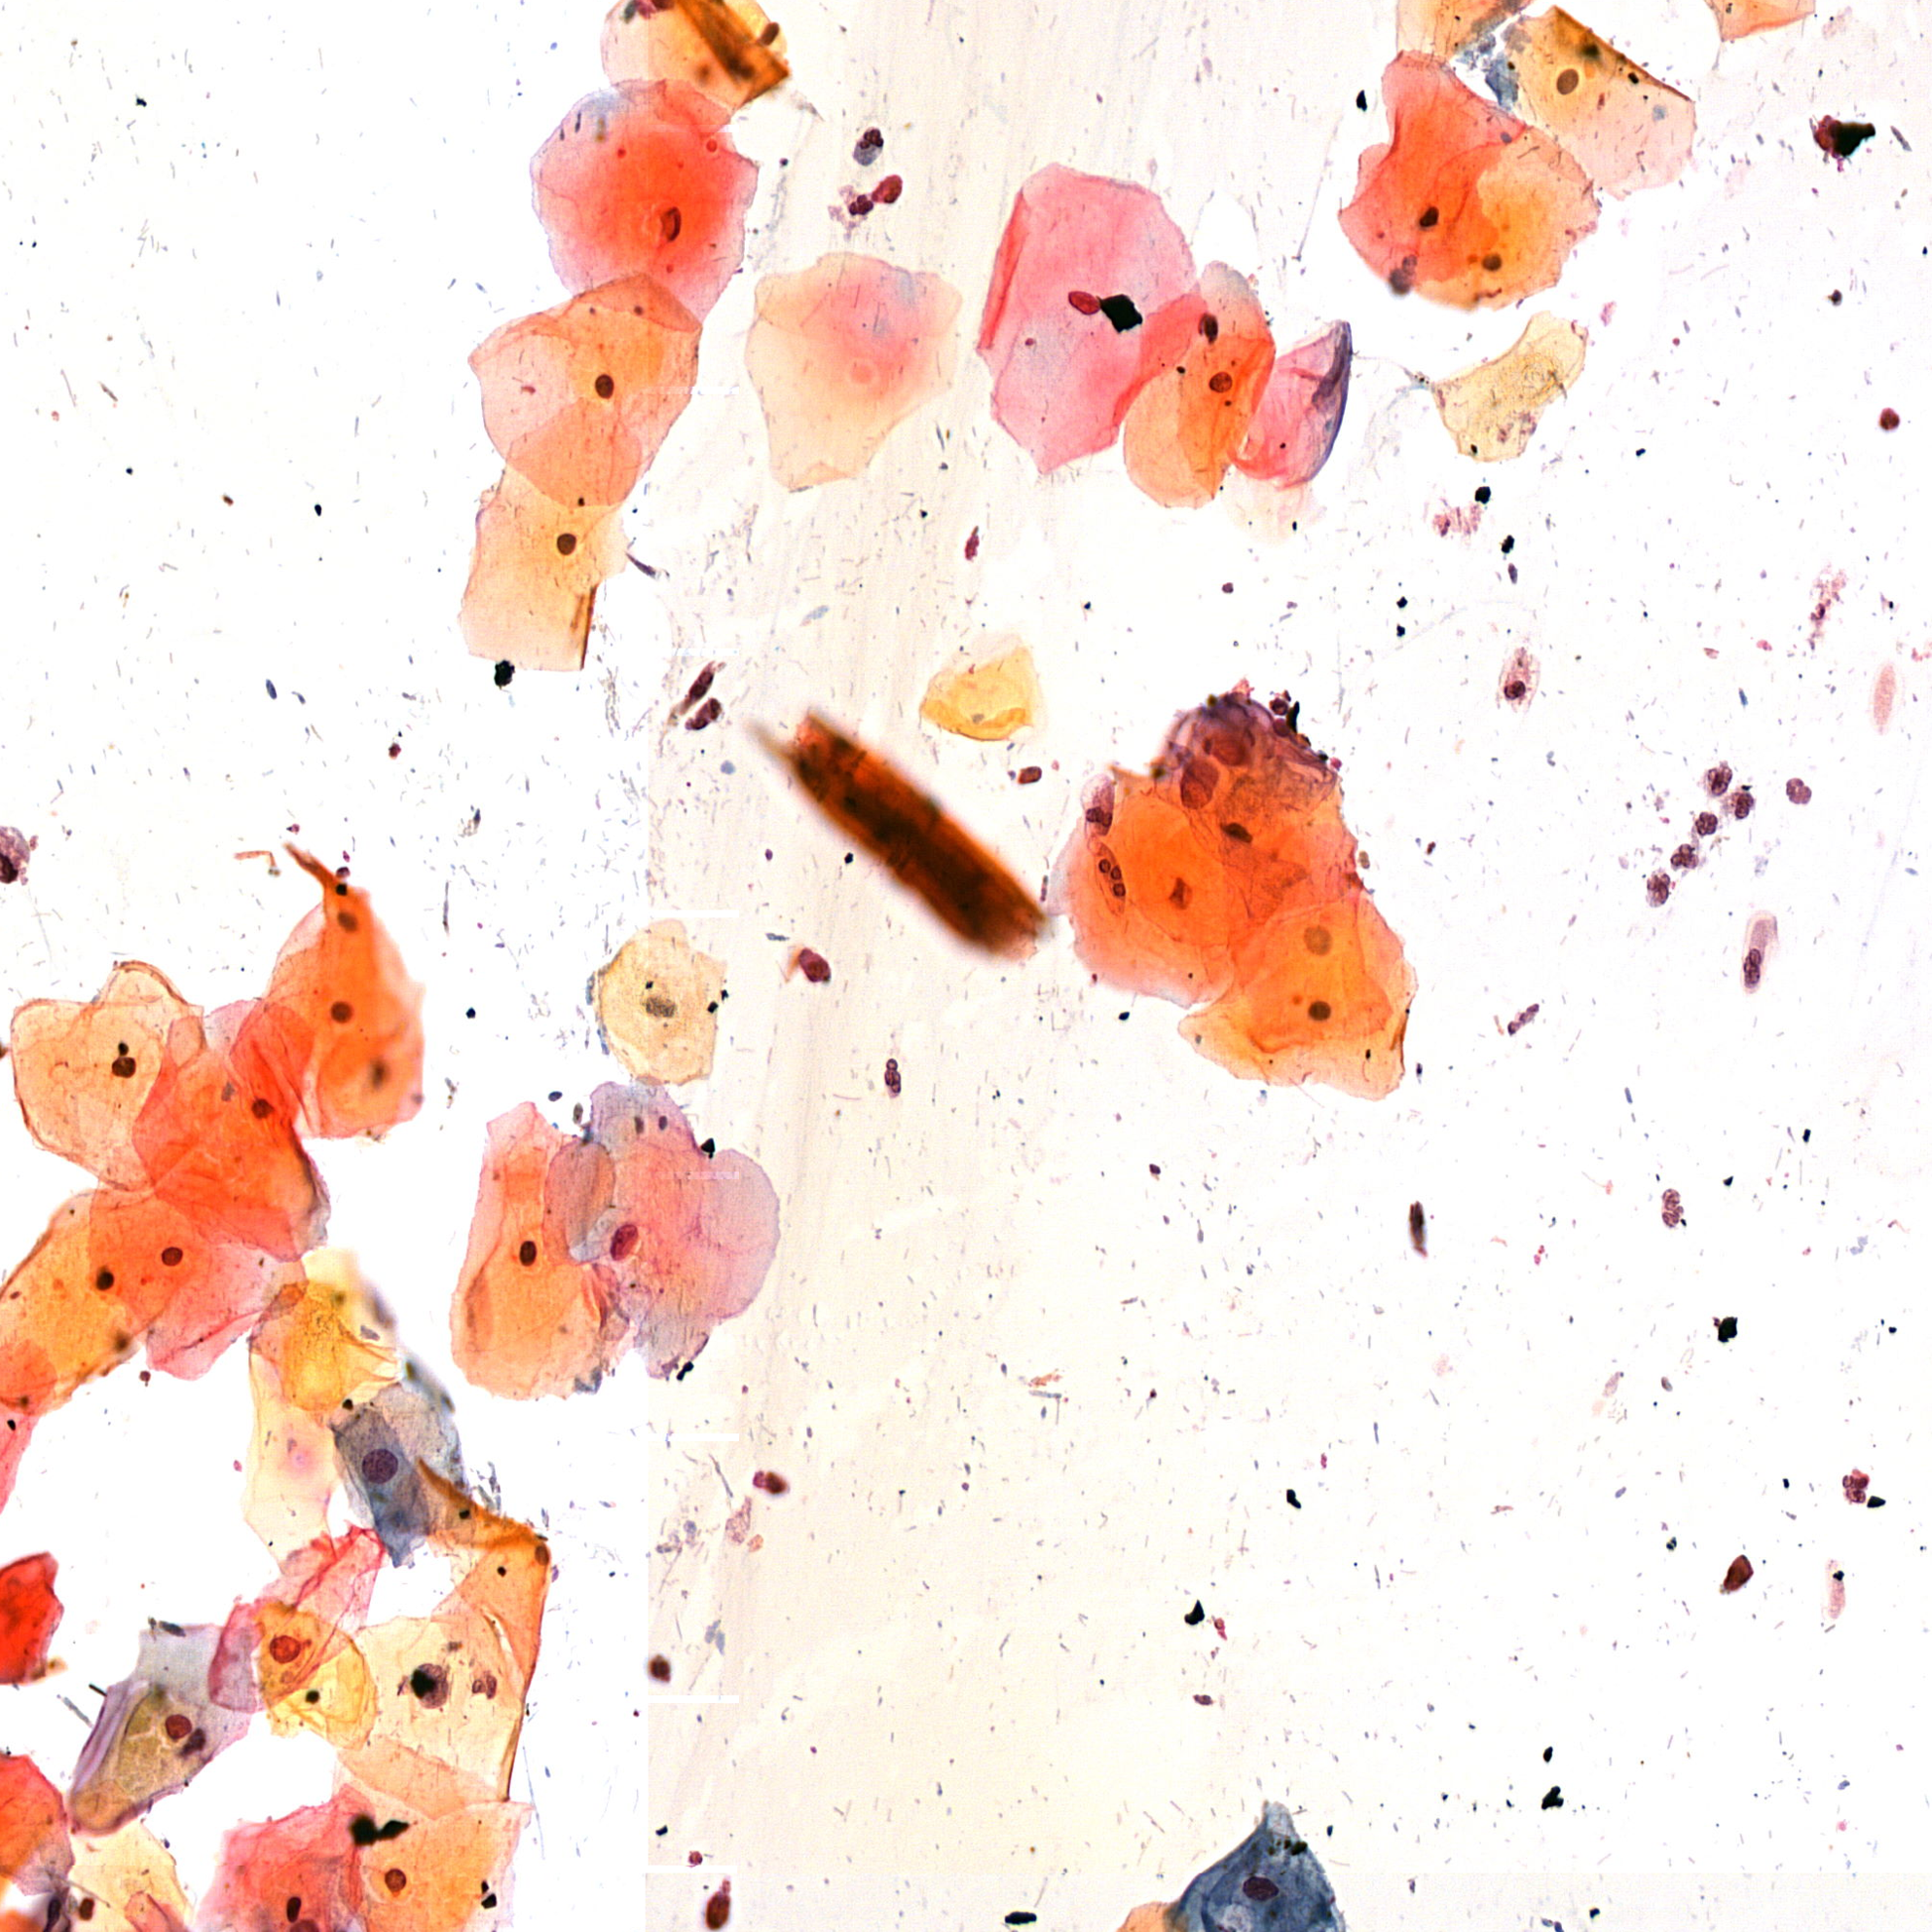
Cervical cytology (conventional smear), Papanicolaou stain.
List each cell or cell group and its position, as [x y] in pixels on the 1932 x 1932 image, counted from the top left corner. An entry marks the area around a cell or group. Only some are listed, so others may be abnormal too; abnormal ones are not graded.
Normal, NILM: [1096 314]; [1287 439]; [677 1224]; [175 1718]; [1252 1879]